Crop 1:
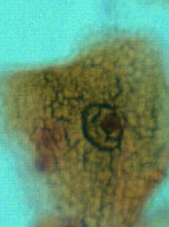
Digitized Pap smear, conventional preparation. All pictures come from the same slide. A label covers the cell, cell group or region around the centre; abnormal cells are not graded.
Seen here: normal, NILM.
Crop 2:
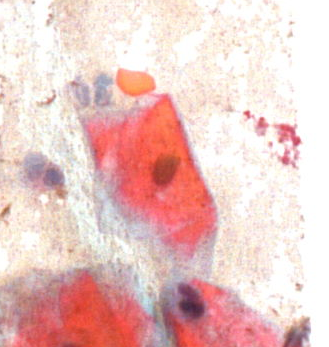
Classified as normal, NILM.
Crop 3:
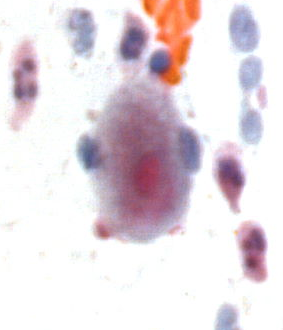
Normal, NILM.
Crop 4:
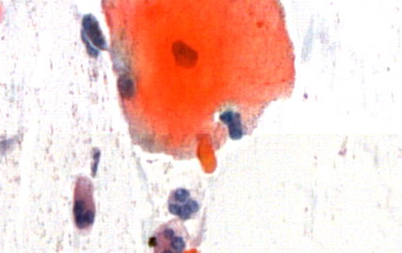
Interpretation: normal, NILM.
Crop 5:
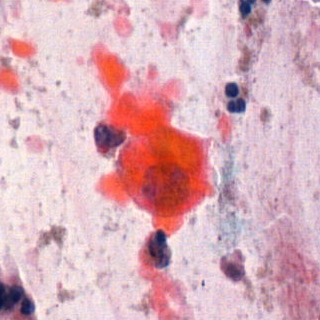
Abnormal cells (epithelial cell abnormality).
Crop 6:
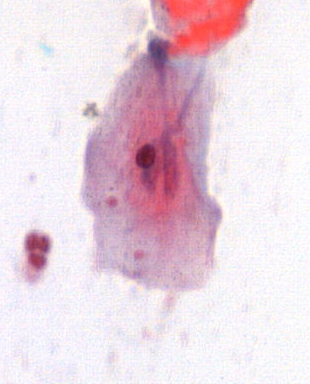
Seen here: normal, NILM.
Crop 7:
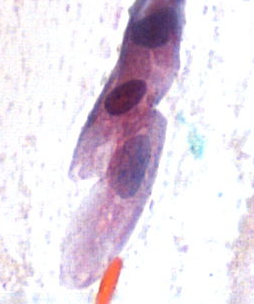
Classified as abnormal cells (epithelial cell abnormality).
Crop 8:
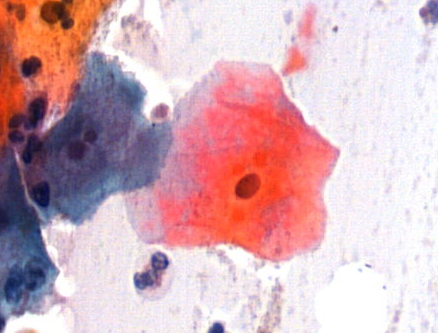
Read as normal, NILM.